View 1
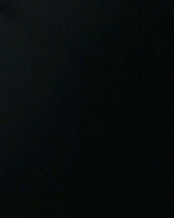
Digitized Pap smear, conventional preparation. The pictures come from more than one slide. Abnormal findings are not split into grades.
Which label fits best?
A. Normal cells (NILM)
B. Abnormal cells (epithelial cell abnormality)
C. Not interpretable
C. Not interpretable
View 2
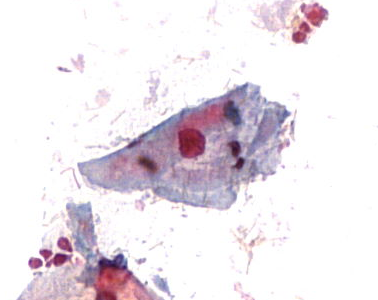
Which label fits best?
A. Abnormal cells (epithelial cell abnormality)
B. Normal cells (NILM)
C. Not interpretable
B. Normal cells (NILM)
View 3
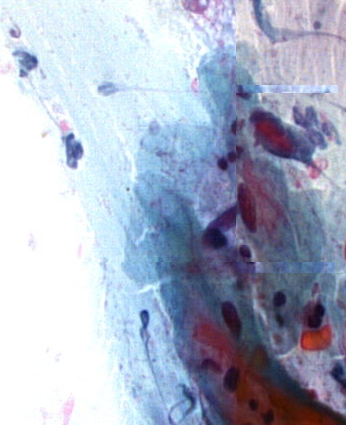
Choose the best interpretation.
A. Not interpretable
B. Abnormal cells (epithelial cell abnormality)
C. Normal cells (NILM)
B. Abnormal cells (epithelial cell abnormality)